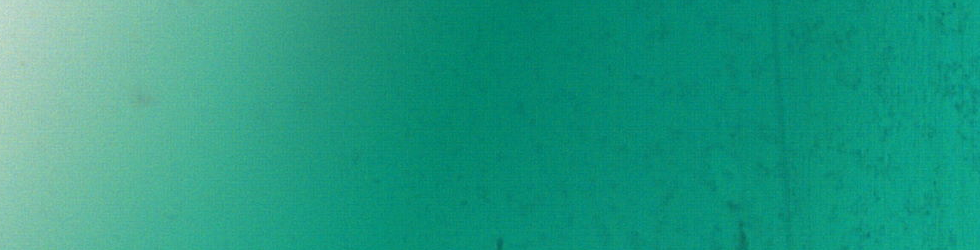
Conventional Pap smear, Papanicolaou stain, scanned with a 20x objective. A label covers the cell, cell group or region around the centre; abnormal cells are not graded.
Interpretation: unsuitable for assessment.